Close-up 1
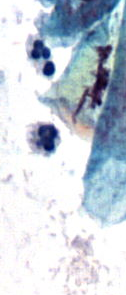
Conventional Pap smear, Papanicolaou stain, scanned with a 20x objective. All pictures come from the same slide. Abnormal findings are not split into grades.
{"screening_result": "abnormal cells (epithelial cell abnormality)"}
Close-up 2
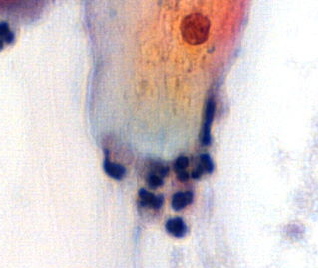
{"screening_result": "not interpretable"}
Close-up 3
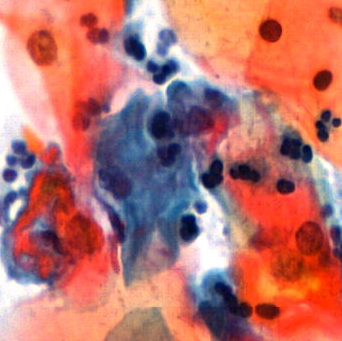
{"screening_result": "abnormal cells (epithelial cell abnormality)"}
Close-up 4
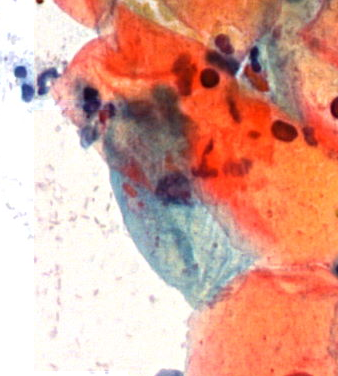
{"screening_result": "normal cells (NILM)"}
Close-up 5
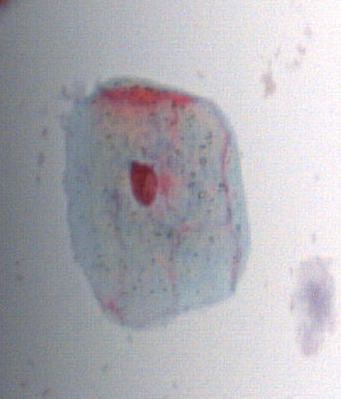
{"screening_result": "normal cells (NILM)"}
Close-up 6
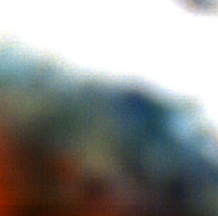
{"screening_result": "not interpretable"}